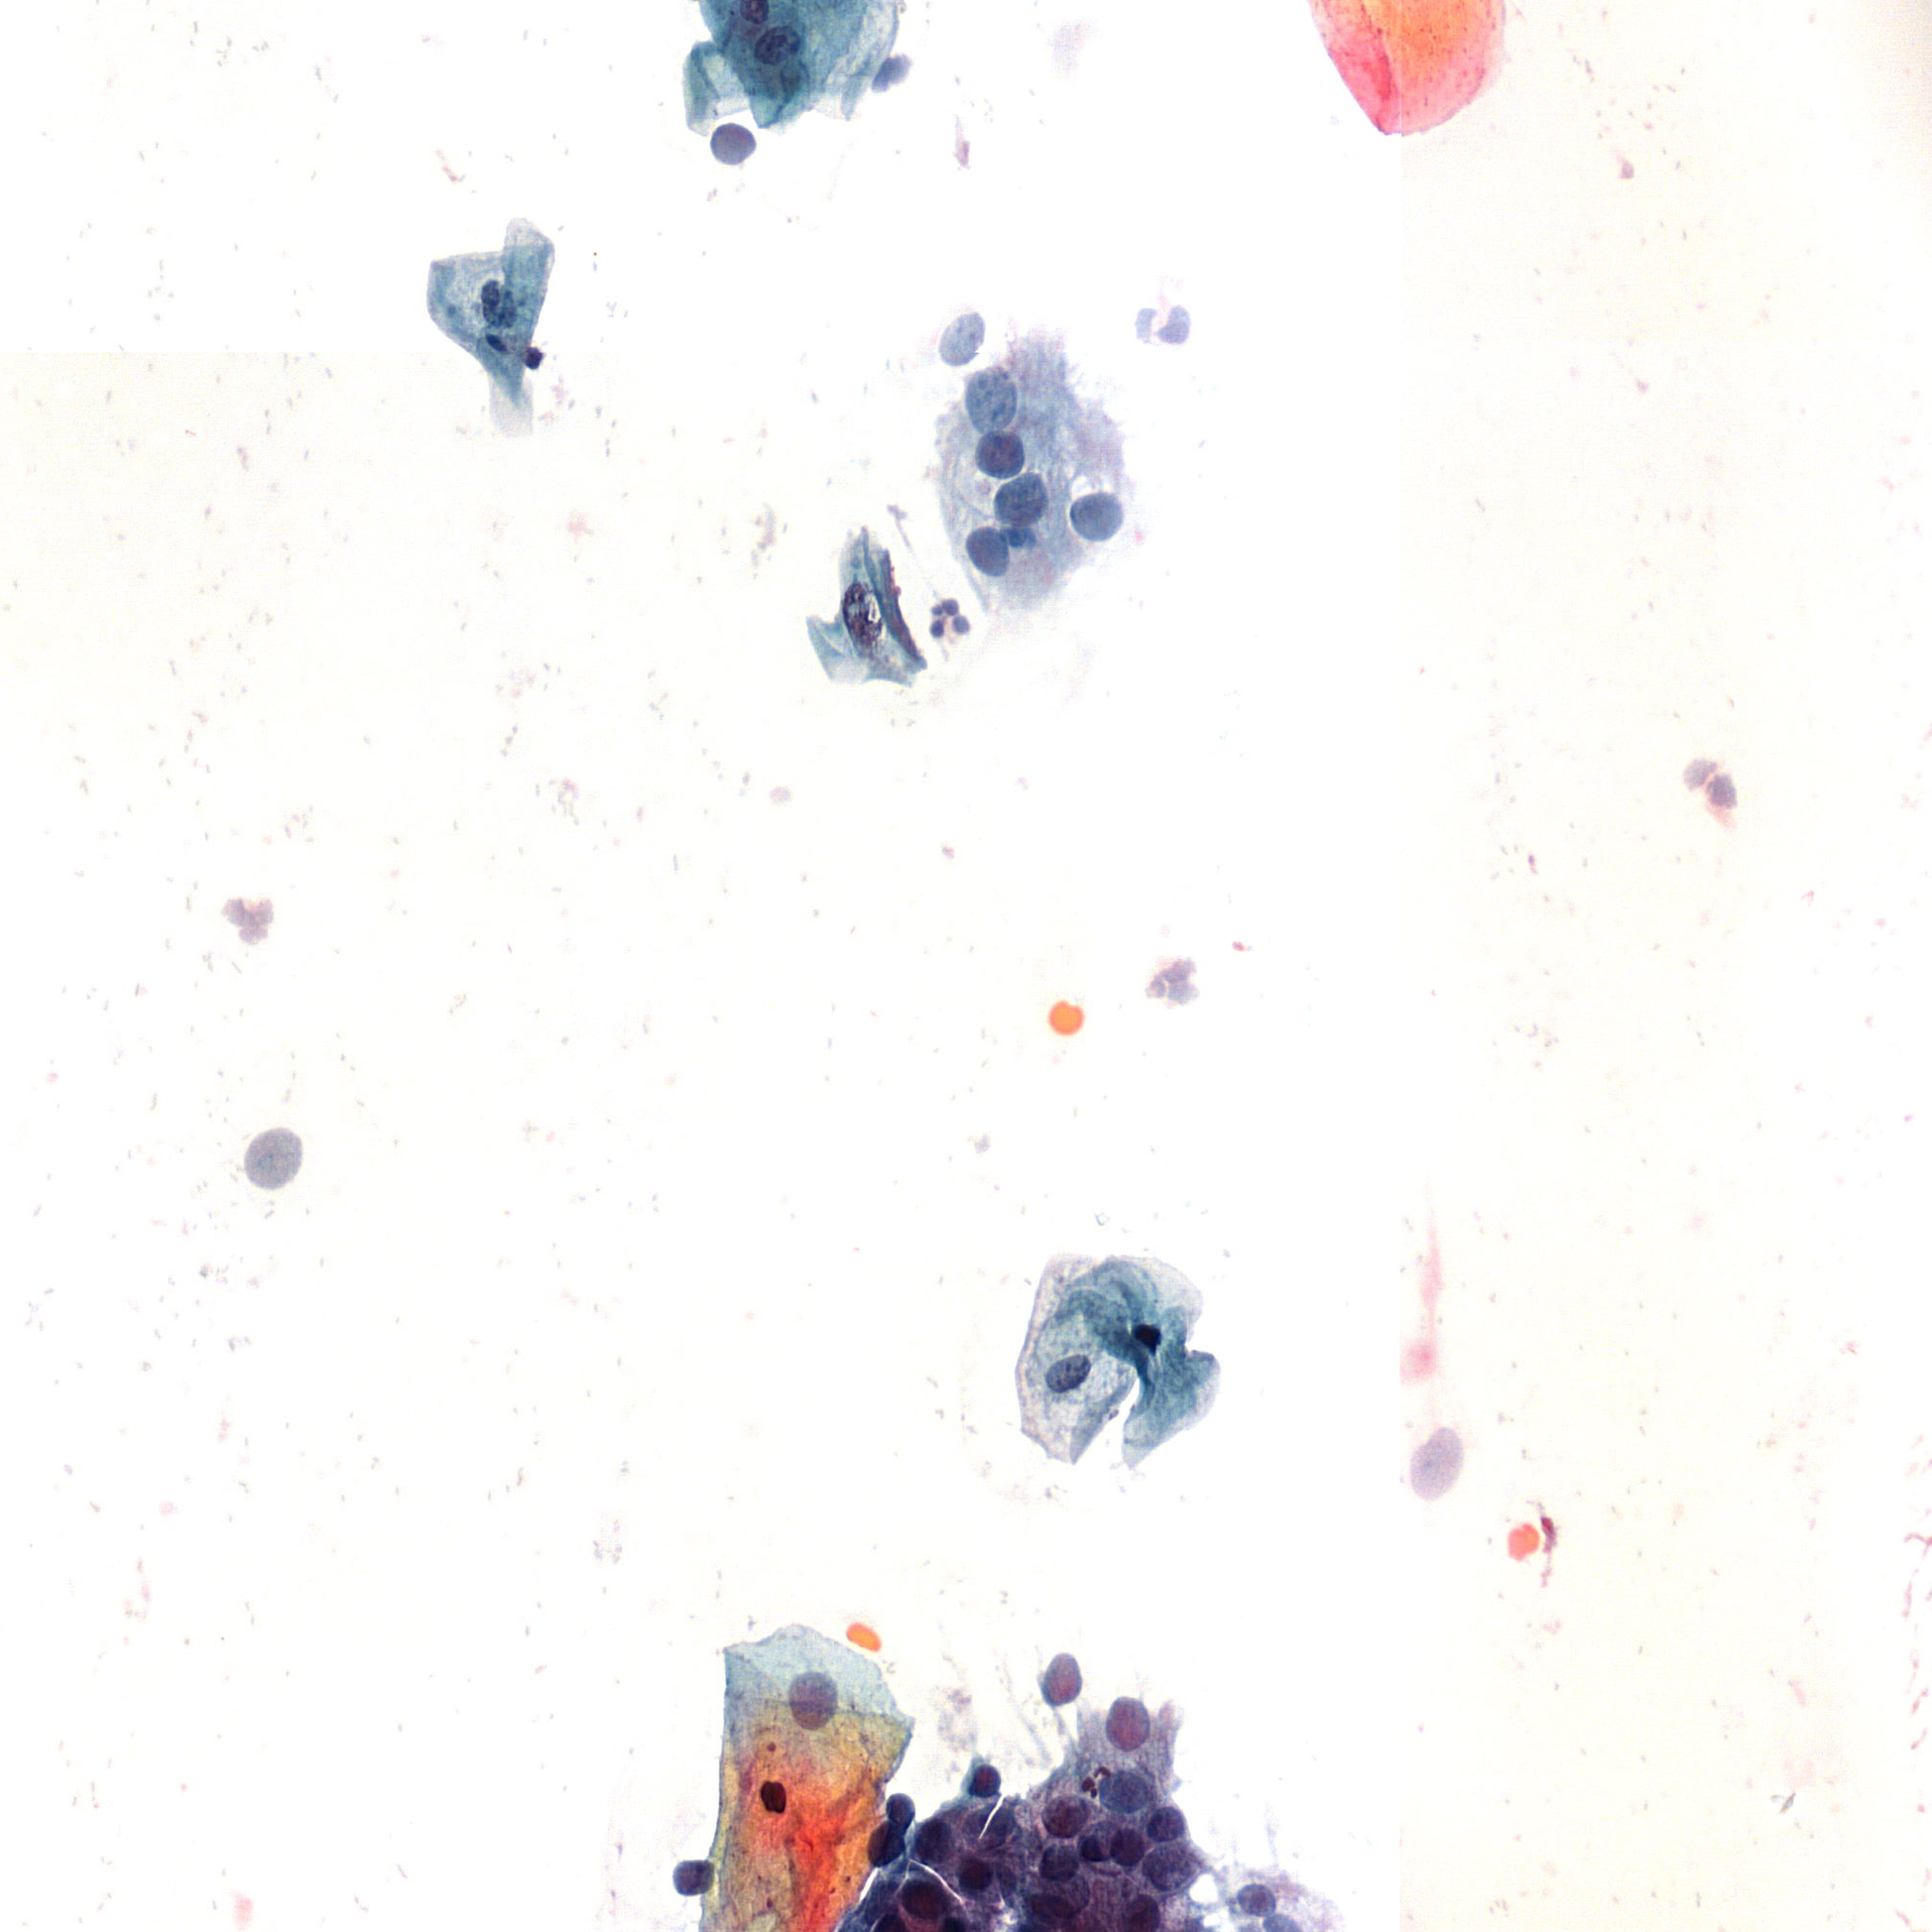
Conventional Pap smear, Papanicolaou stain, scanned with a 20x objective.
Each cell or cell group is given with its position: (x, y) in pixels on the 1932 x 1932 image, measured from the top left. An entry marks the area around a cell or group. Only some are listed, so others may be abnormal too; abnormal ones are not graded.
No epithelial abnormality (NILM) at (791, 56)
Abnormal epithelial cells at (484, 314)
No epithelial abnormality (NILM) at (1136, 1353)
No epithelial abnormality (NILM) at (1170, 1887)